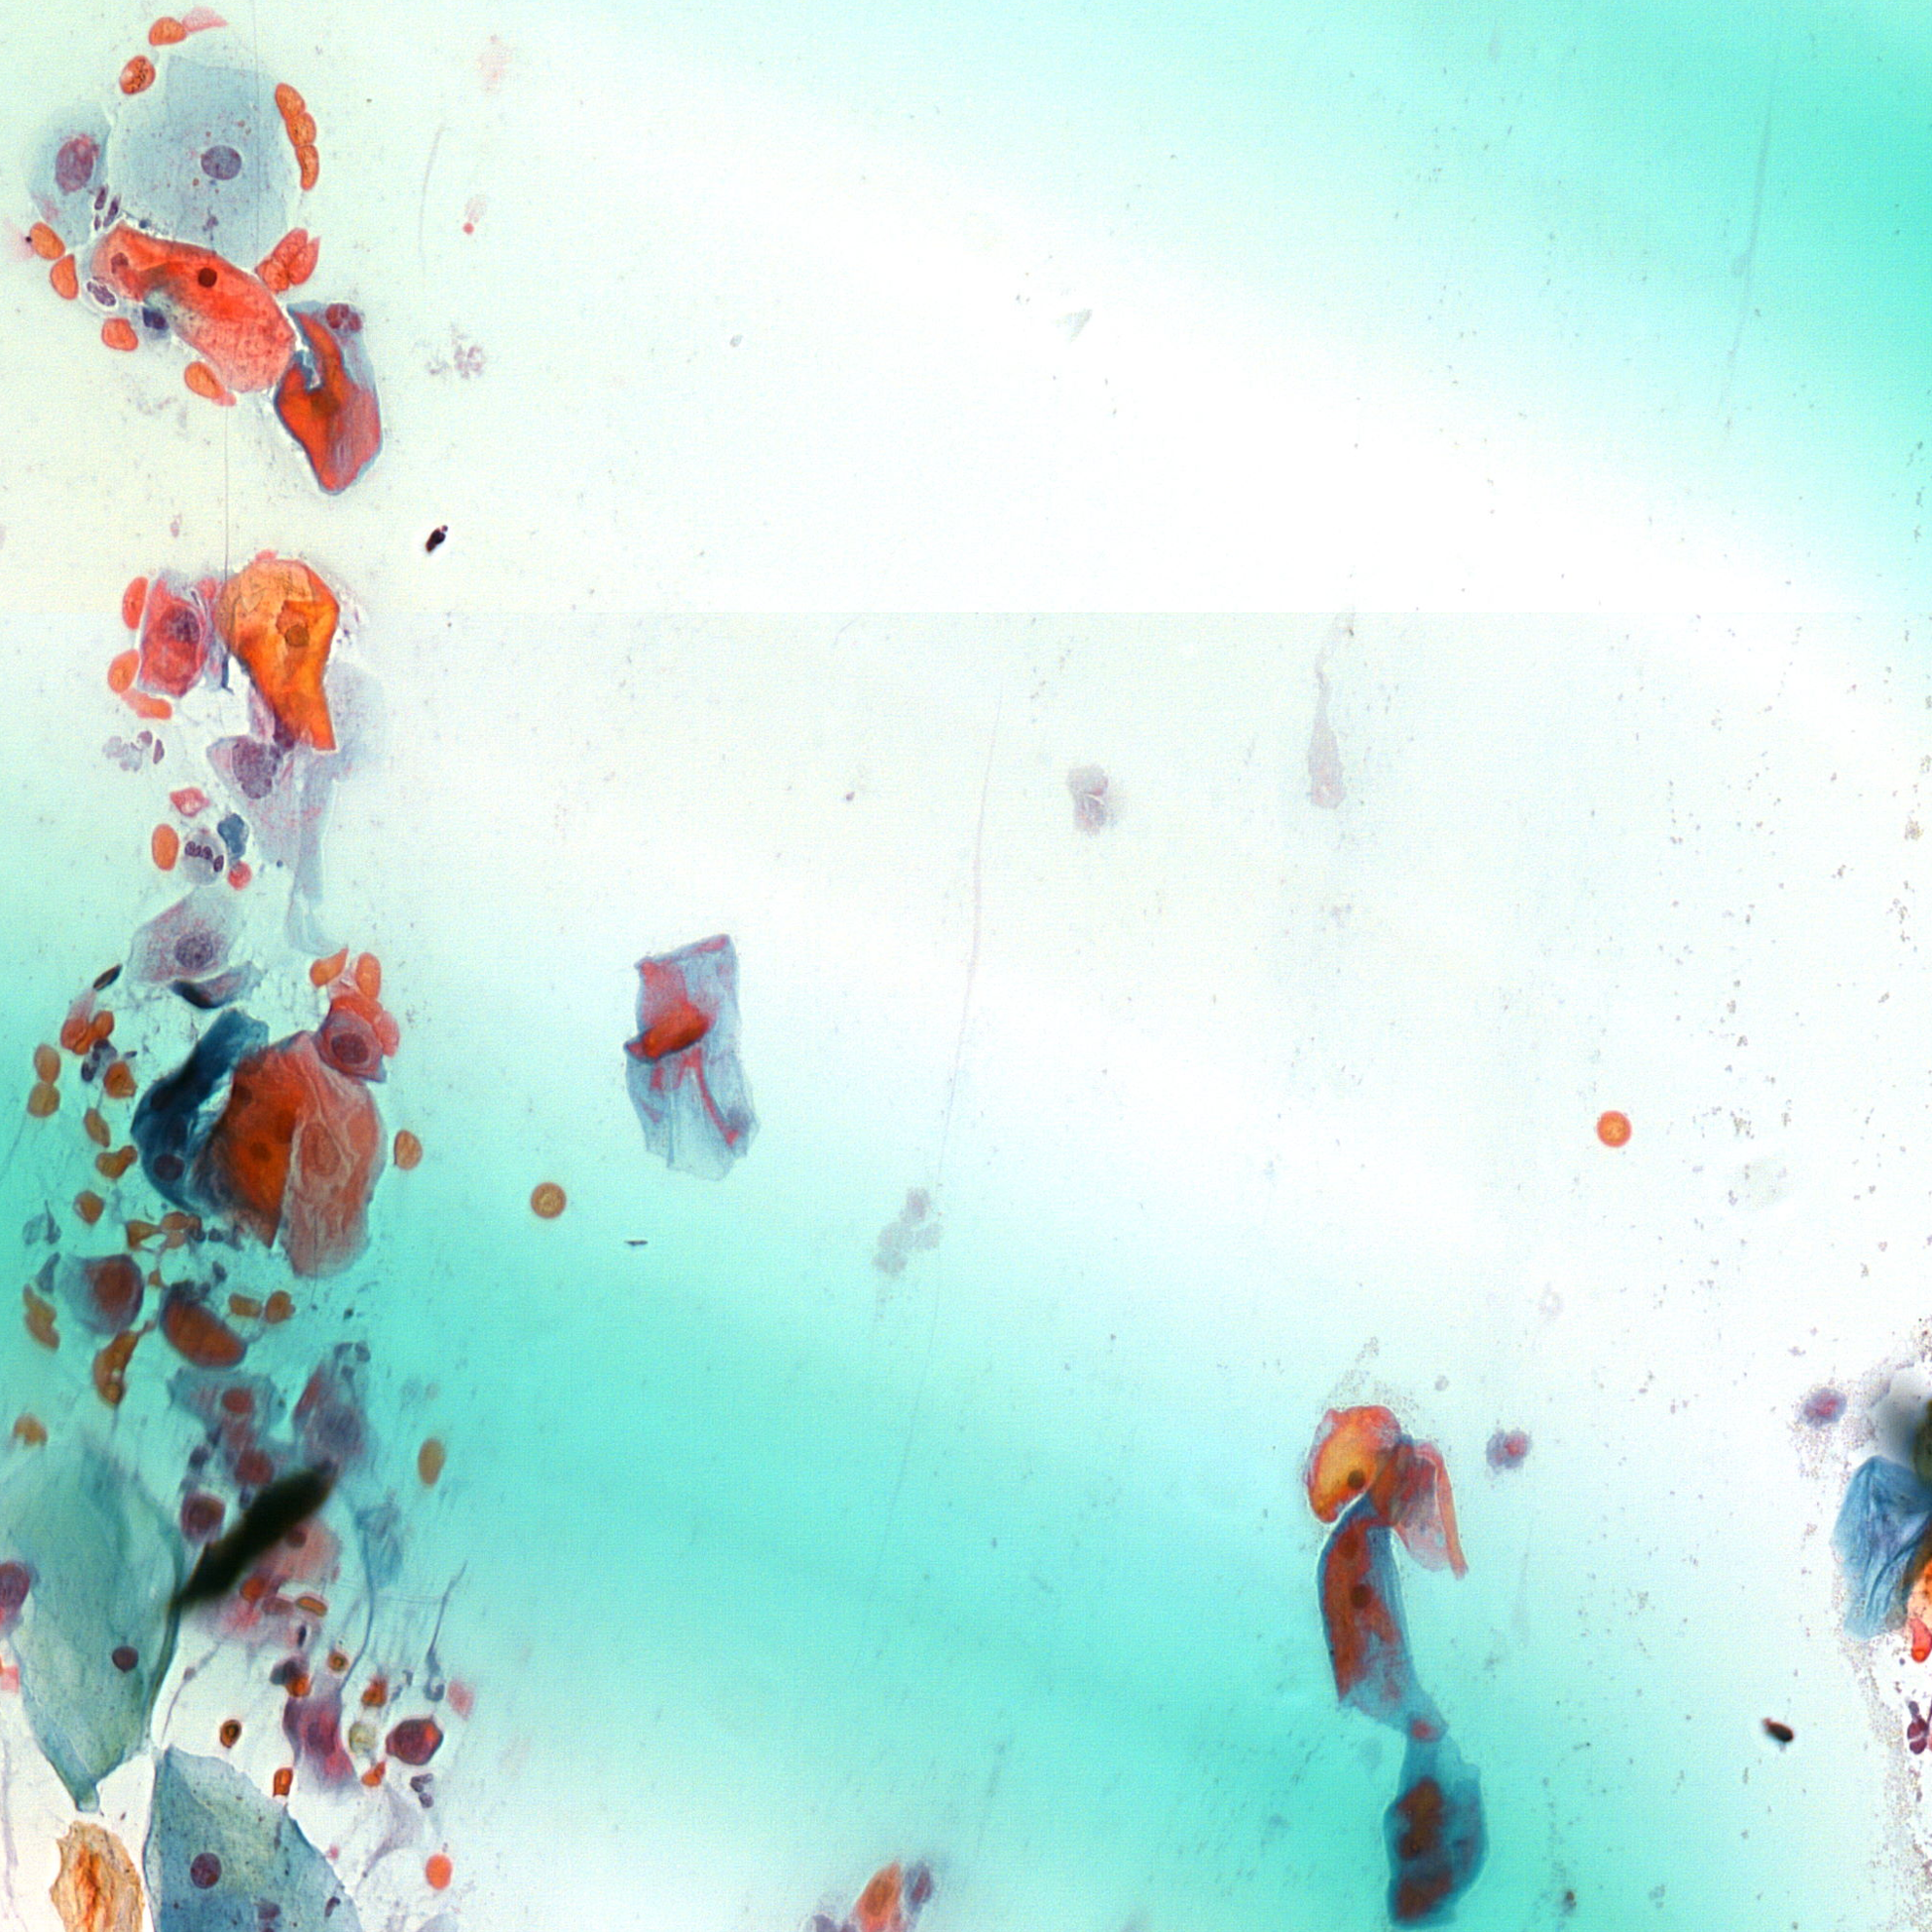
Cervical cytology (conventional smear), Papanicolaou stain.
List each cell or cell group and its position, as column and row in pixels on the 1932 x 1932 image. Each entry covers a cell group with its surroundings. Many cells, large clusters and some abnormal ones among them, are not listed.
- column 104, row 1660: no epithelial abnormality (NILM)
- column 251, row 1828: no epithelial abnormality (NILM)